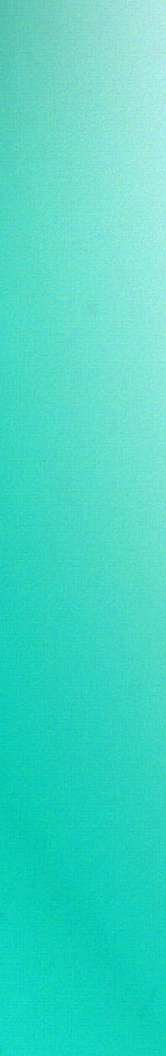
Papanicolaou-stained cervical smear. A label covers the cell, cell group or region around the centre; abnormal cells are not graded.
Classified as unsuitable for assessment.